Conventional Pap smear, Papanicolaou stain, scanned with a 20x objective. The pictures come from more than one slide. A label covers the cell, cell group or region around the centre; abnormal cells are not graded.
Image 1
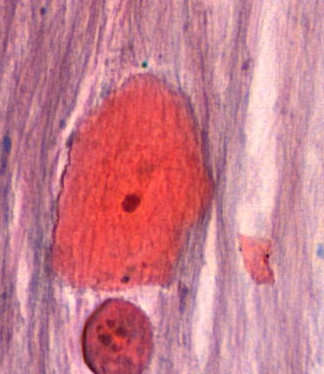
{"screening_result": "normal cells (NILM)"}
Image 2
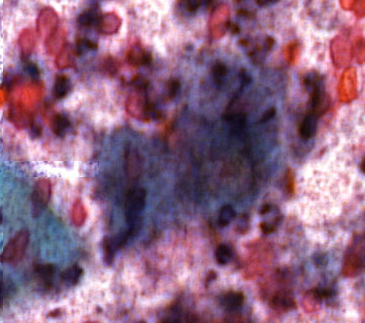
{"screening_result": "not interpretable"}
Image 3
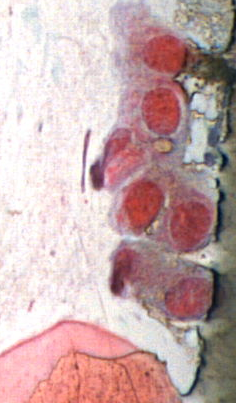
{"screening_result": "abnormal cells (epithelial cell abnormality)"}
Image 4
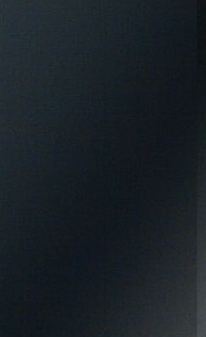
{"screening_result": "not interpretable"}
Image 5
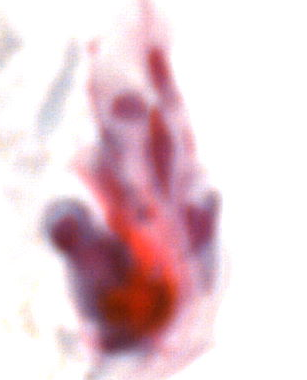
{"screening_result": "not interpretable"}
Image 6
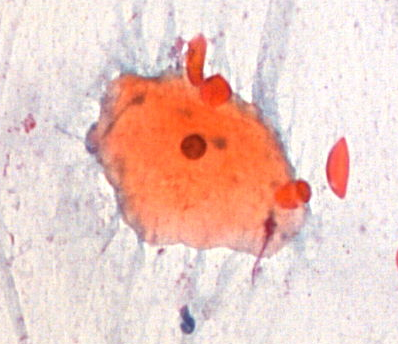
{"screening_result": "normal cells (NILM)"}